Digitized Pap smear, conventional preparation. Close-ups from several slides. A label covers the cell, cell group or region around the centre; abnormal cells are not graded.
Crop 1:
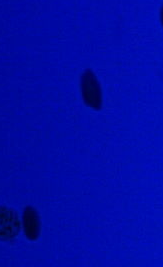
{"screening_result": "not interpretable"}
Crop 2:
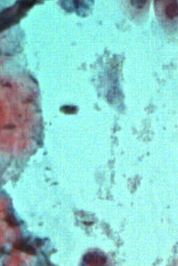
{"screening_result": "not interpretable"}
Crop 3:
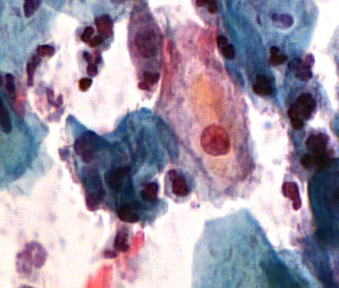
{"screening_result": "normal cells (NILM)"}
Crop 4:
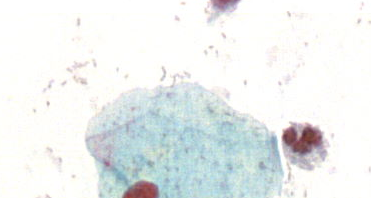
{"screening_result": "not interpretable"}